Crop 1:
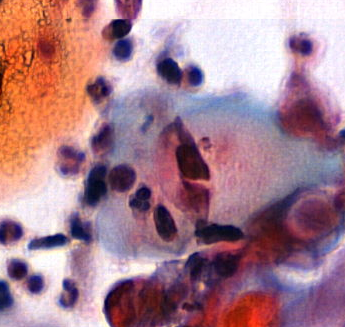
Digitized Pap smear, conventional preparation.
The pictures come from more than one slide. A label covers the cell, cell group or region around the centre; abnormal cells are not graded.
Interpretation: epithelial cell abnormality.
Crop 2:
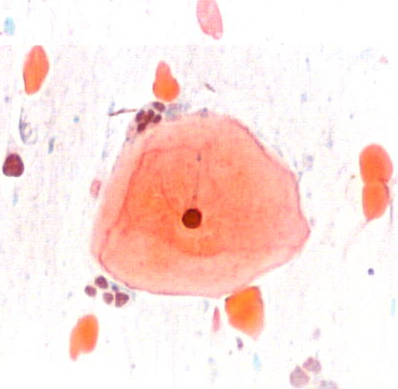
Normal cells (NILM).
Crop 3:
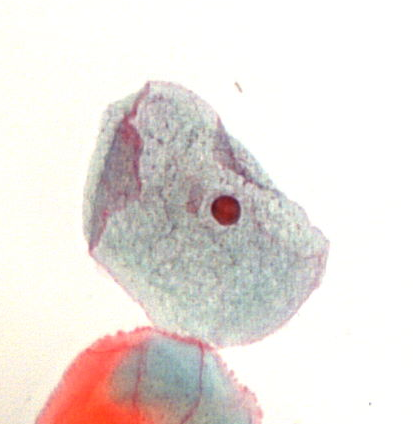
Seen here: normal cells (NILM).
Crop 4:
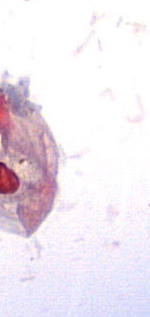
Seen here: not suitable for evaluation.
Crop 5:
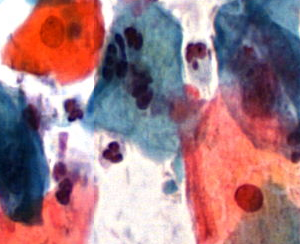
Seen here: normal cells (NILM).